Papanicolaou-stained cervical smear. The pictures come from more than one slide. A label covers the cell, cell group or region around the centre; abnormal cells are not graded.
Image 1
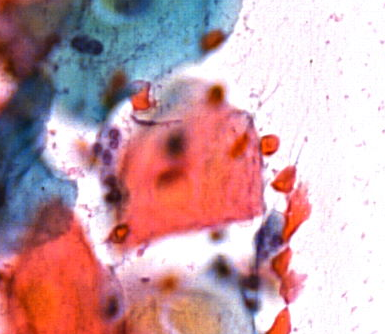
Seen here: not interpretable.
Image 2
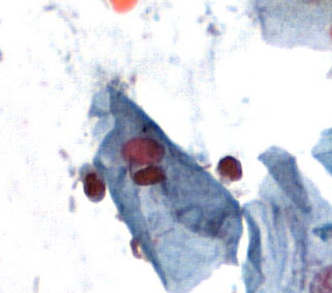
Negative for intraepithelial lesion or malignancy (NILM).
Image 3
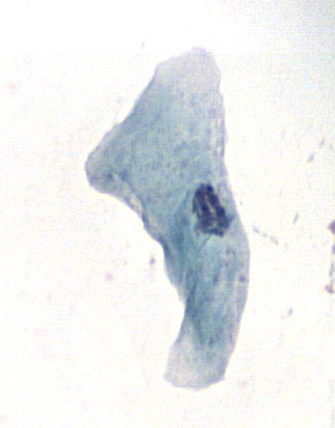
Classified as epithelial cell abnormality.
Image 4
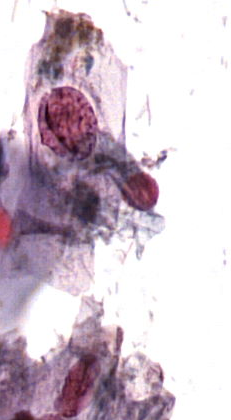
Interpretation: epithelial cell abnormality.